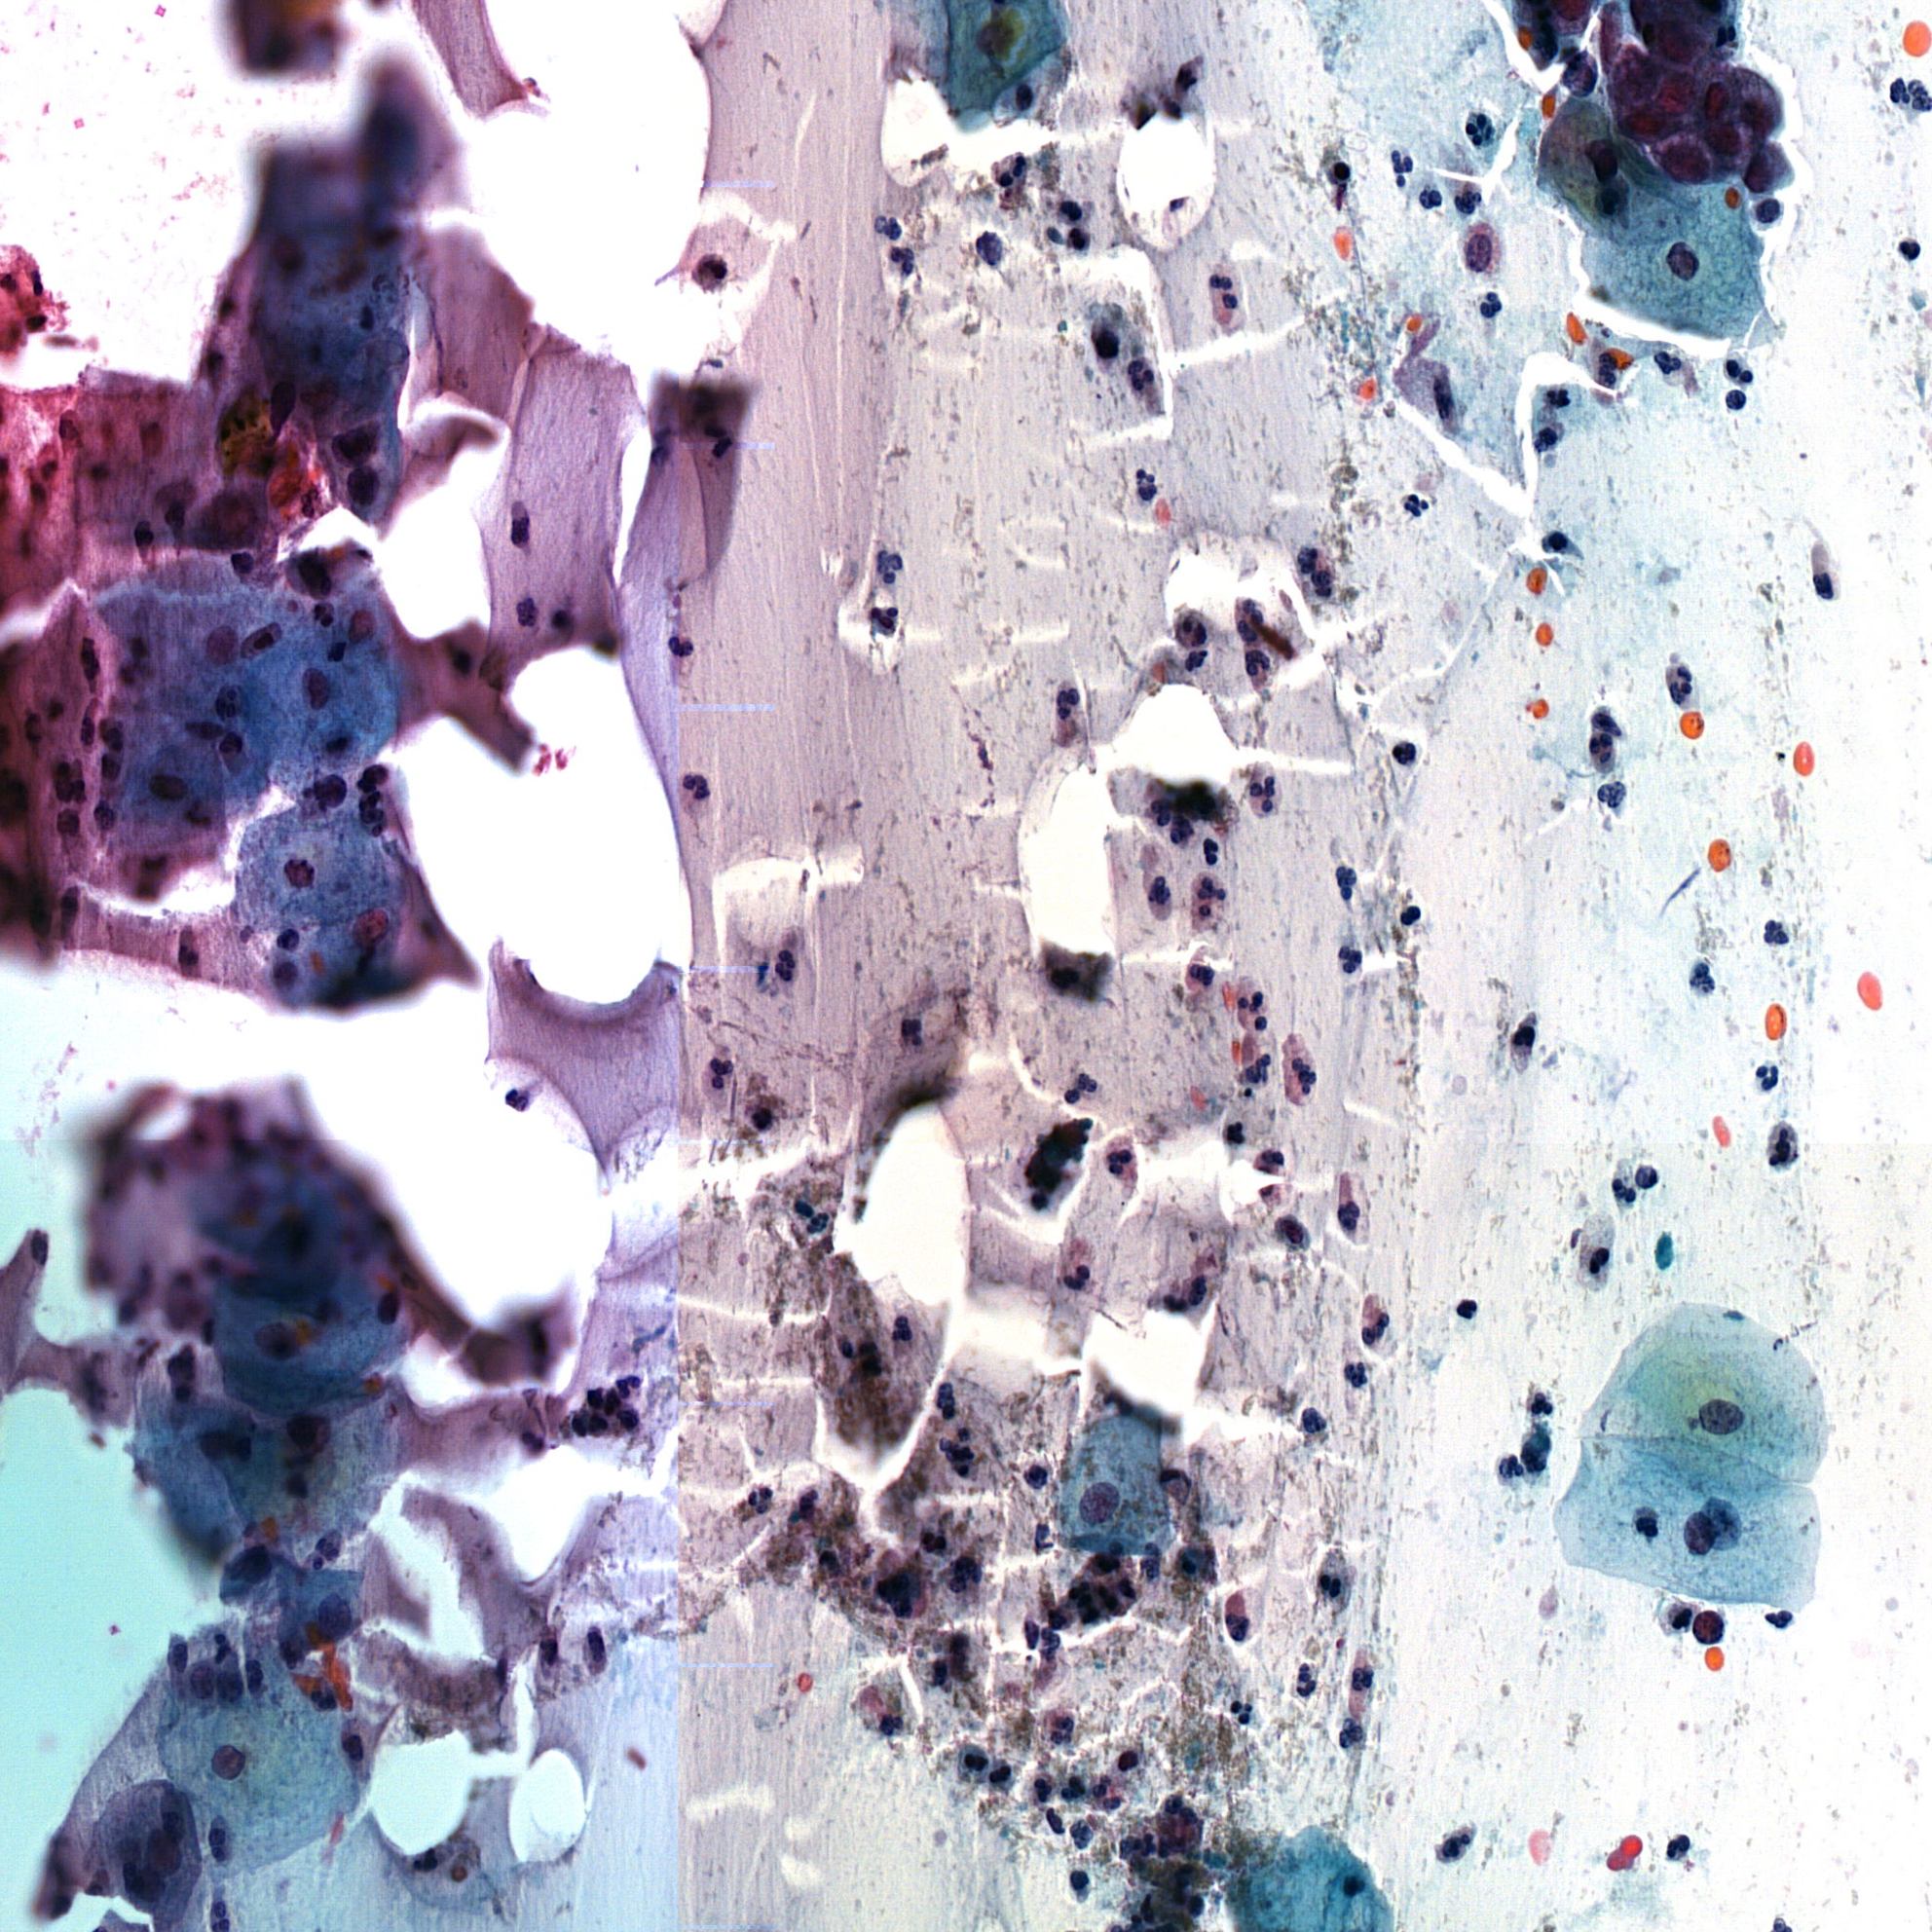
Papanicolaou-stained cervical smear.
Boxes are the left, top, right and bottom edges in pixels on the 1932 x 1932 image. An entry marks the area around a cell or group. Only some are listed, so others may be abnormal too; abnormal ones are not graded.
Normal, NILM: left=1485, top=85, right=1857, bottom=431; left=116, top=1067, right=488, bottom=1502; left=1464, top=1210, right=1913, bottom=1703